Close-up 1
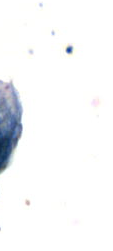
Digitized Pap smear, conventional preparation.
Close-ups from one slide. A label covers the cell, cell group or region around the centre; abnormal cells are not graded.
Read as not interpretable.
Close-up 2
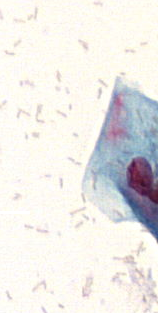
Seen here: not interpretable.
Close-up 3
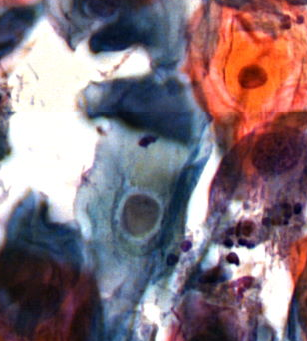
Seen here: normal cells (NILM).
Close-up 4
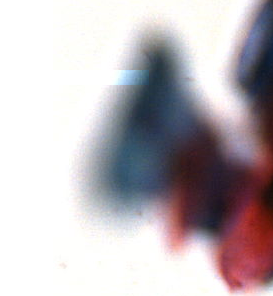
Seen here: not interpretable.
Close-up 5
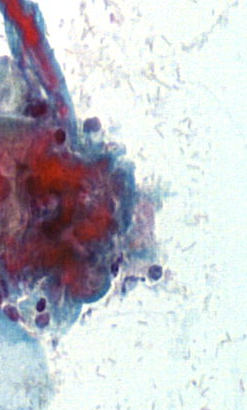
Read as not interpretable.
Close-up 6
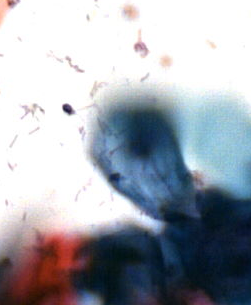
Classified as not interpretable.